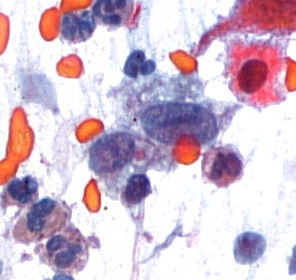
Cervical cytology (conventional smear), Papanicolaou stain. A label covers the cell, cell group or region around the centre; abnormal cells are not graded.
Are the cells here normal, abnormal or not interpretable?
Read as epithelial cell abnormality.